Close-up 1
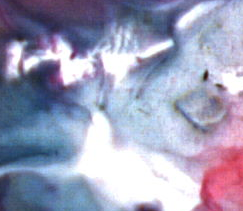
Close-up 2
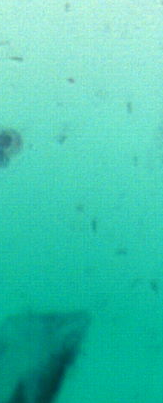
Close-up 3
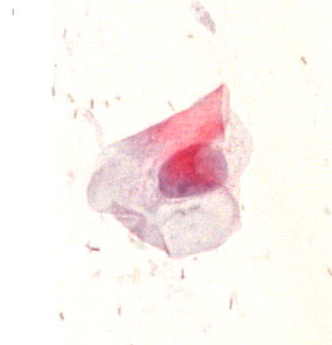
Papanicolaou-stained cervical smear.
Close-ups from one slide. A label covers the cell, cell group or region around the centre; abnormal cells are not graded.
{"close-up_1": "not interpretable", "close-up_2": "not interpretable", "close-up_3": "abnormal cells (epithelial cell abnormality)"}